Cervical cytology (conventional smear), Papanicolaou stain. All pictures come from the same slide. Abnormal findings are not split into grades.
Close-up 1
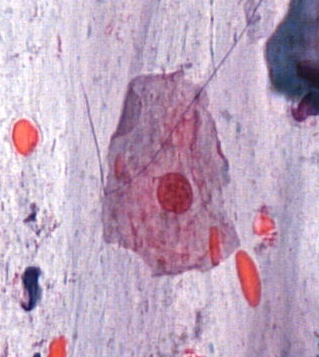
{"screening_result": "normal cells (NILM)"}
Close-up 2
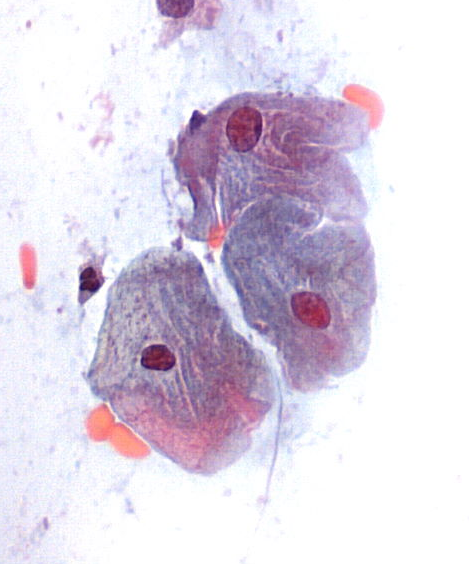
{"screening_result": "normal cells (NILM)"}
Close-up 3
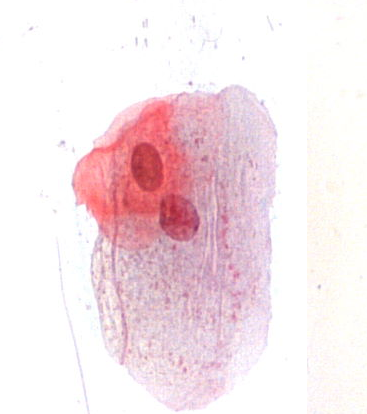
{"screening_result": "normal cells (NILM)"}
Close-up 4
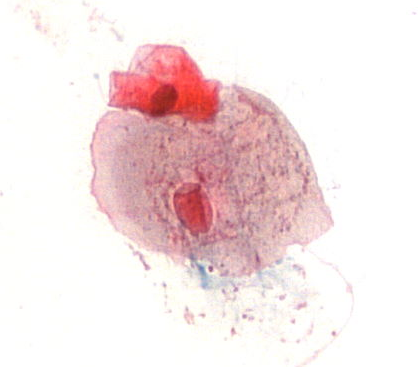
{"screening_result": "normal cells (NILM)"}
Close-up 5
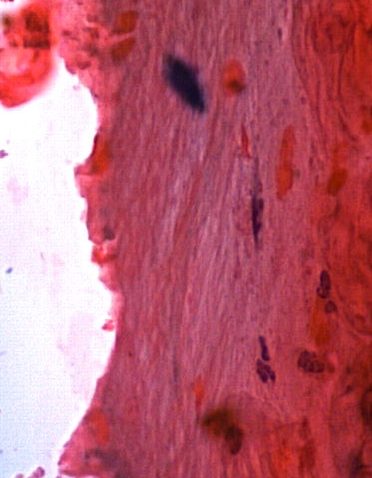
{"screening_result": "not interpretable"}
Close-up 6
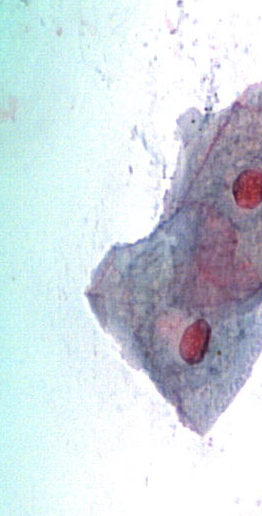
{"screening_result": "normal cells (NILM)"}